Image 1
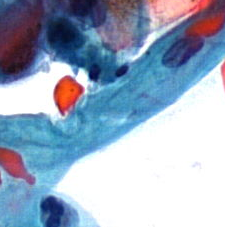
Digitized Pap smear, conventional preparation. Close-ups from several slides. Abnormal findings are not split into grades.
Screening result: epithelial cell abnormality
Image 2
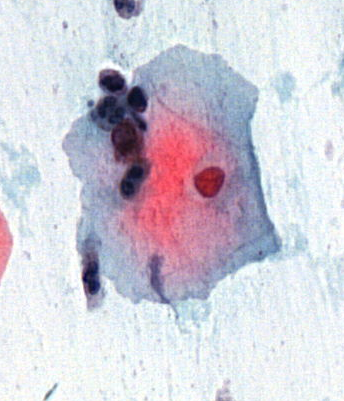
Screening result: no epithelial abnormality (NILM)
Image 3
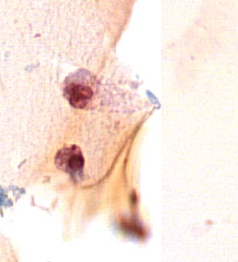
Screening result: epithelial cell abnormality
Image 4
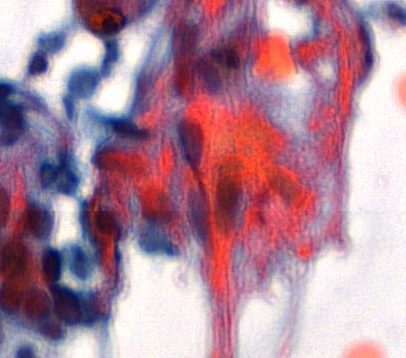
Screening result: epithelial cell abnormality
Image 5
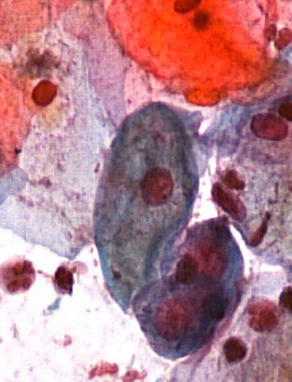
Screening result: epithelial cell abnormality